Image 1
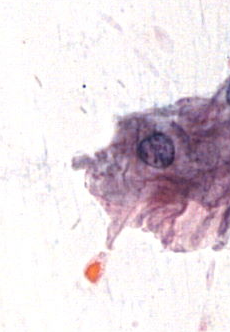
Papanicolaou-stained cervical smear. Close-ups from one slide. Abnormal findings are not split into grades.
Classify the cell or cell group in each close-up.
Normal, NILM.
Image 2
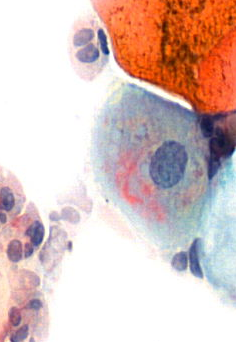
Abnormal cells (epithelial cell abnormality).
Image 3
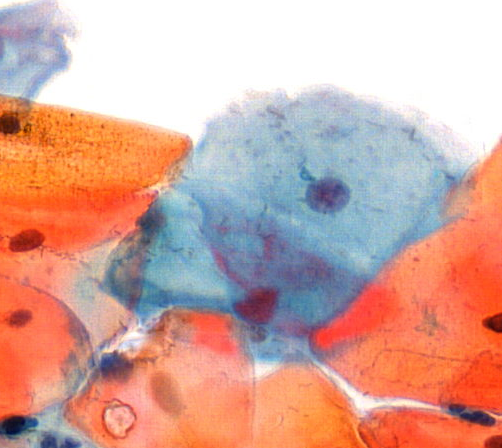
Interpretation: normal, NILM.
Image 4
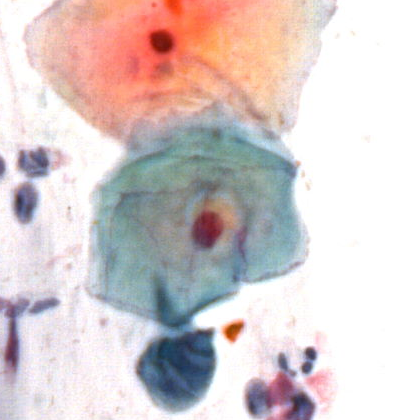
Normal, NILM.
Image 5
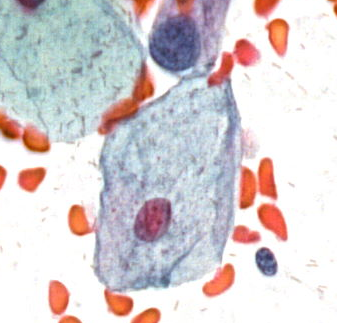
Read as abnormal cells (epithelial cell abnormality).
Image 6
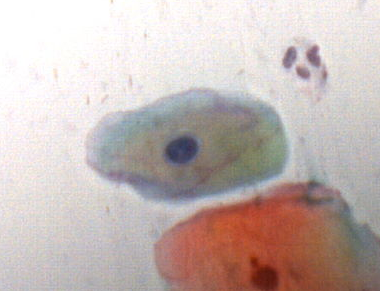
Interpretation: normal, NILM.